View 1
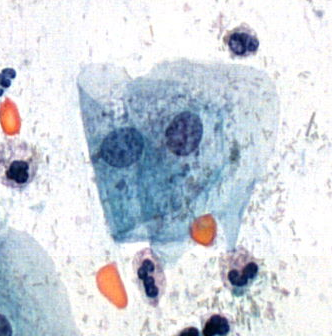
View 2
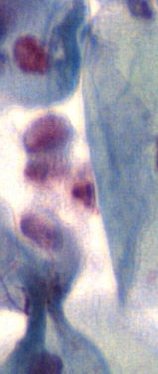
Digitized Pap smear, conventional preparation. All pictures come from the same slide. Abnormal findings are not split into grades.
View 1: negative for intraepithelial lesion or malignancy (NILM)
View 2: negative for intraepithelial lesion or malignancy (NILM)